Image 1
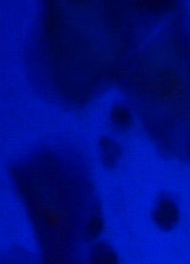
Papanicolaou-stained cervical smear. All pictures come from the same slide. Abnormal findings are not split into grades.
Seen here: not interpretable.
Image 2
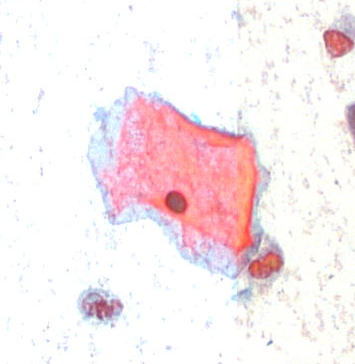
Seen here: negative for intraepithelial lesion or malignancy (NILM).
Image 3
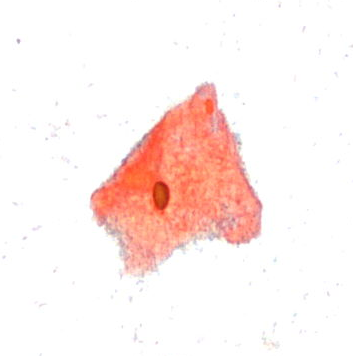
Classified as negative for intraepithelial lesion or malignancy (NILM).
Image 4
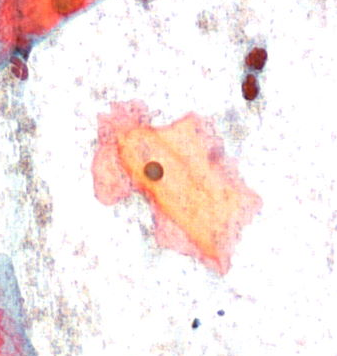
Negative for intraepithelial lesion or malignancy (NILM).